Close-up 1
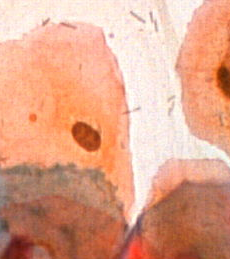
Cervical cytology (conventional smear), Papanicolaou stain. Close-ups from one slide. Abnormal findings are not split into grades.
Screening result: normal, NILM
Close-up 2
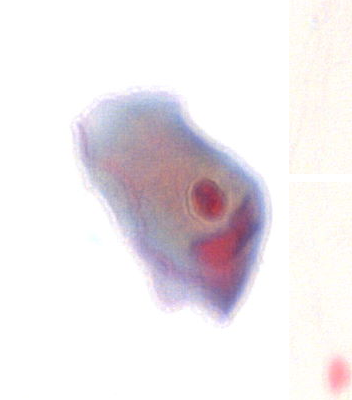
Screening result: normal, NILM
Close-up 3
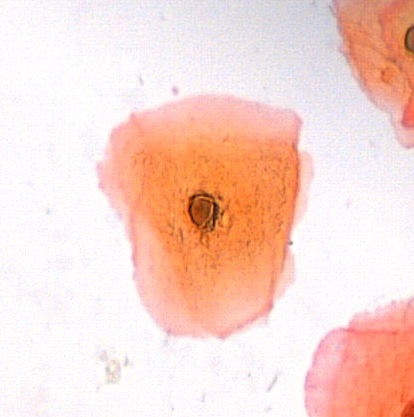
Screening result: normal, NILM
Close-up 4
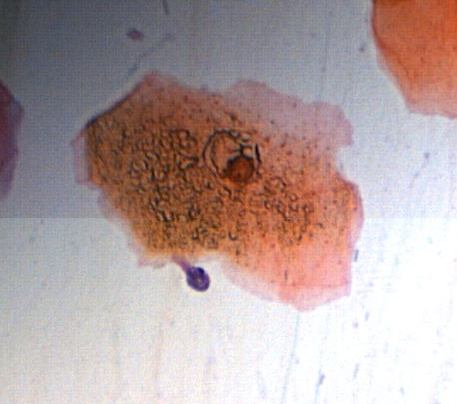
Screening result: normal, NILM
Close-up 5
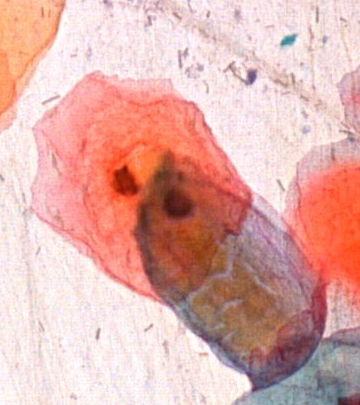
Screening result: normal, NILM